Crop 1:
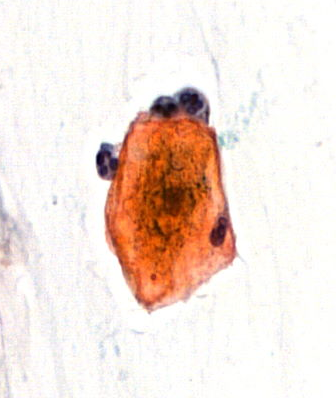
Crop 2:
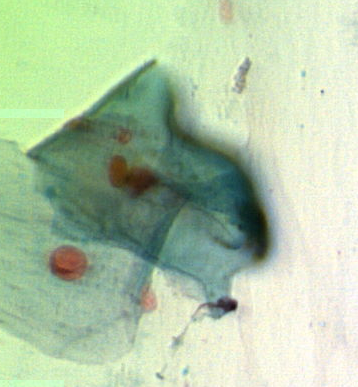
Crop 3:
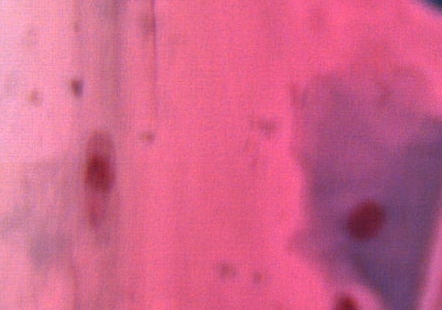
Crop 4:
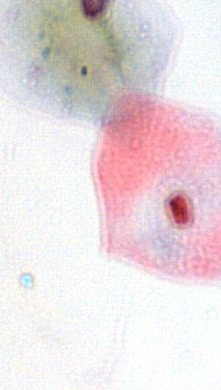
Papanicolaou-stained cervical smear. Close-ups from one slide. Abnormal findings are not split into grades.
Crop 1: no epithelial abnormality (NILM)
Crop 2: no epithelial abnormality (NILM)
Crop 3: not interpretable
Crop 4: not interpretable